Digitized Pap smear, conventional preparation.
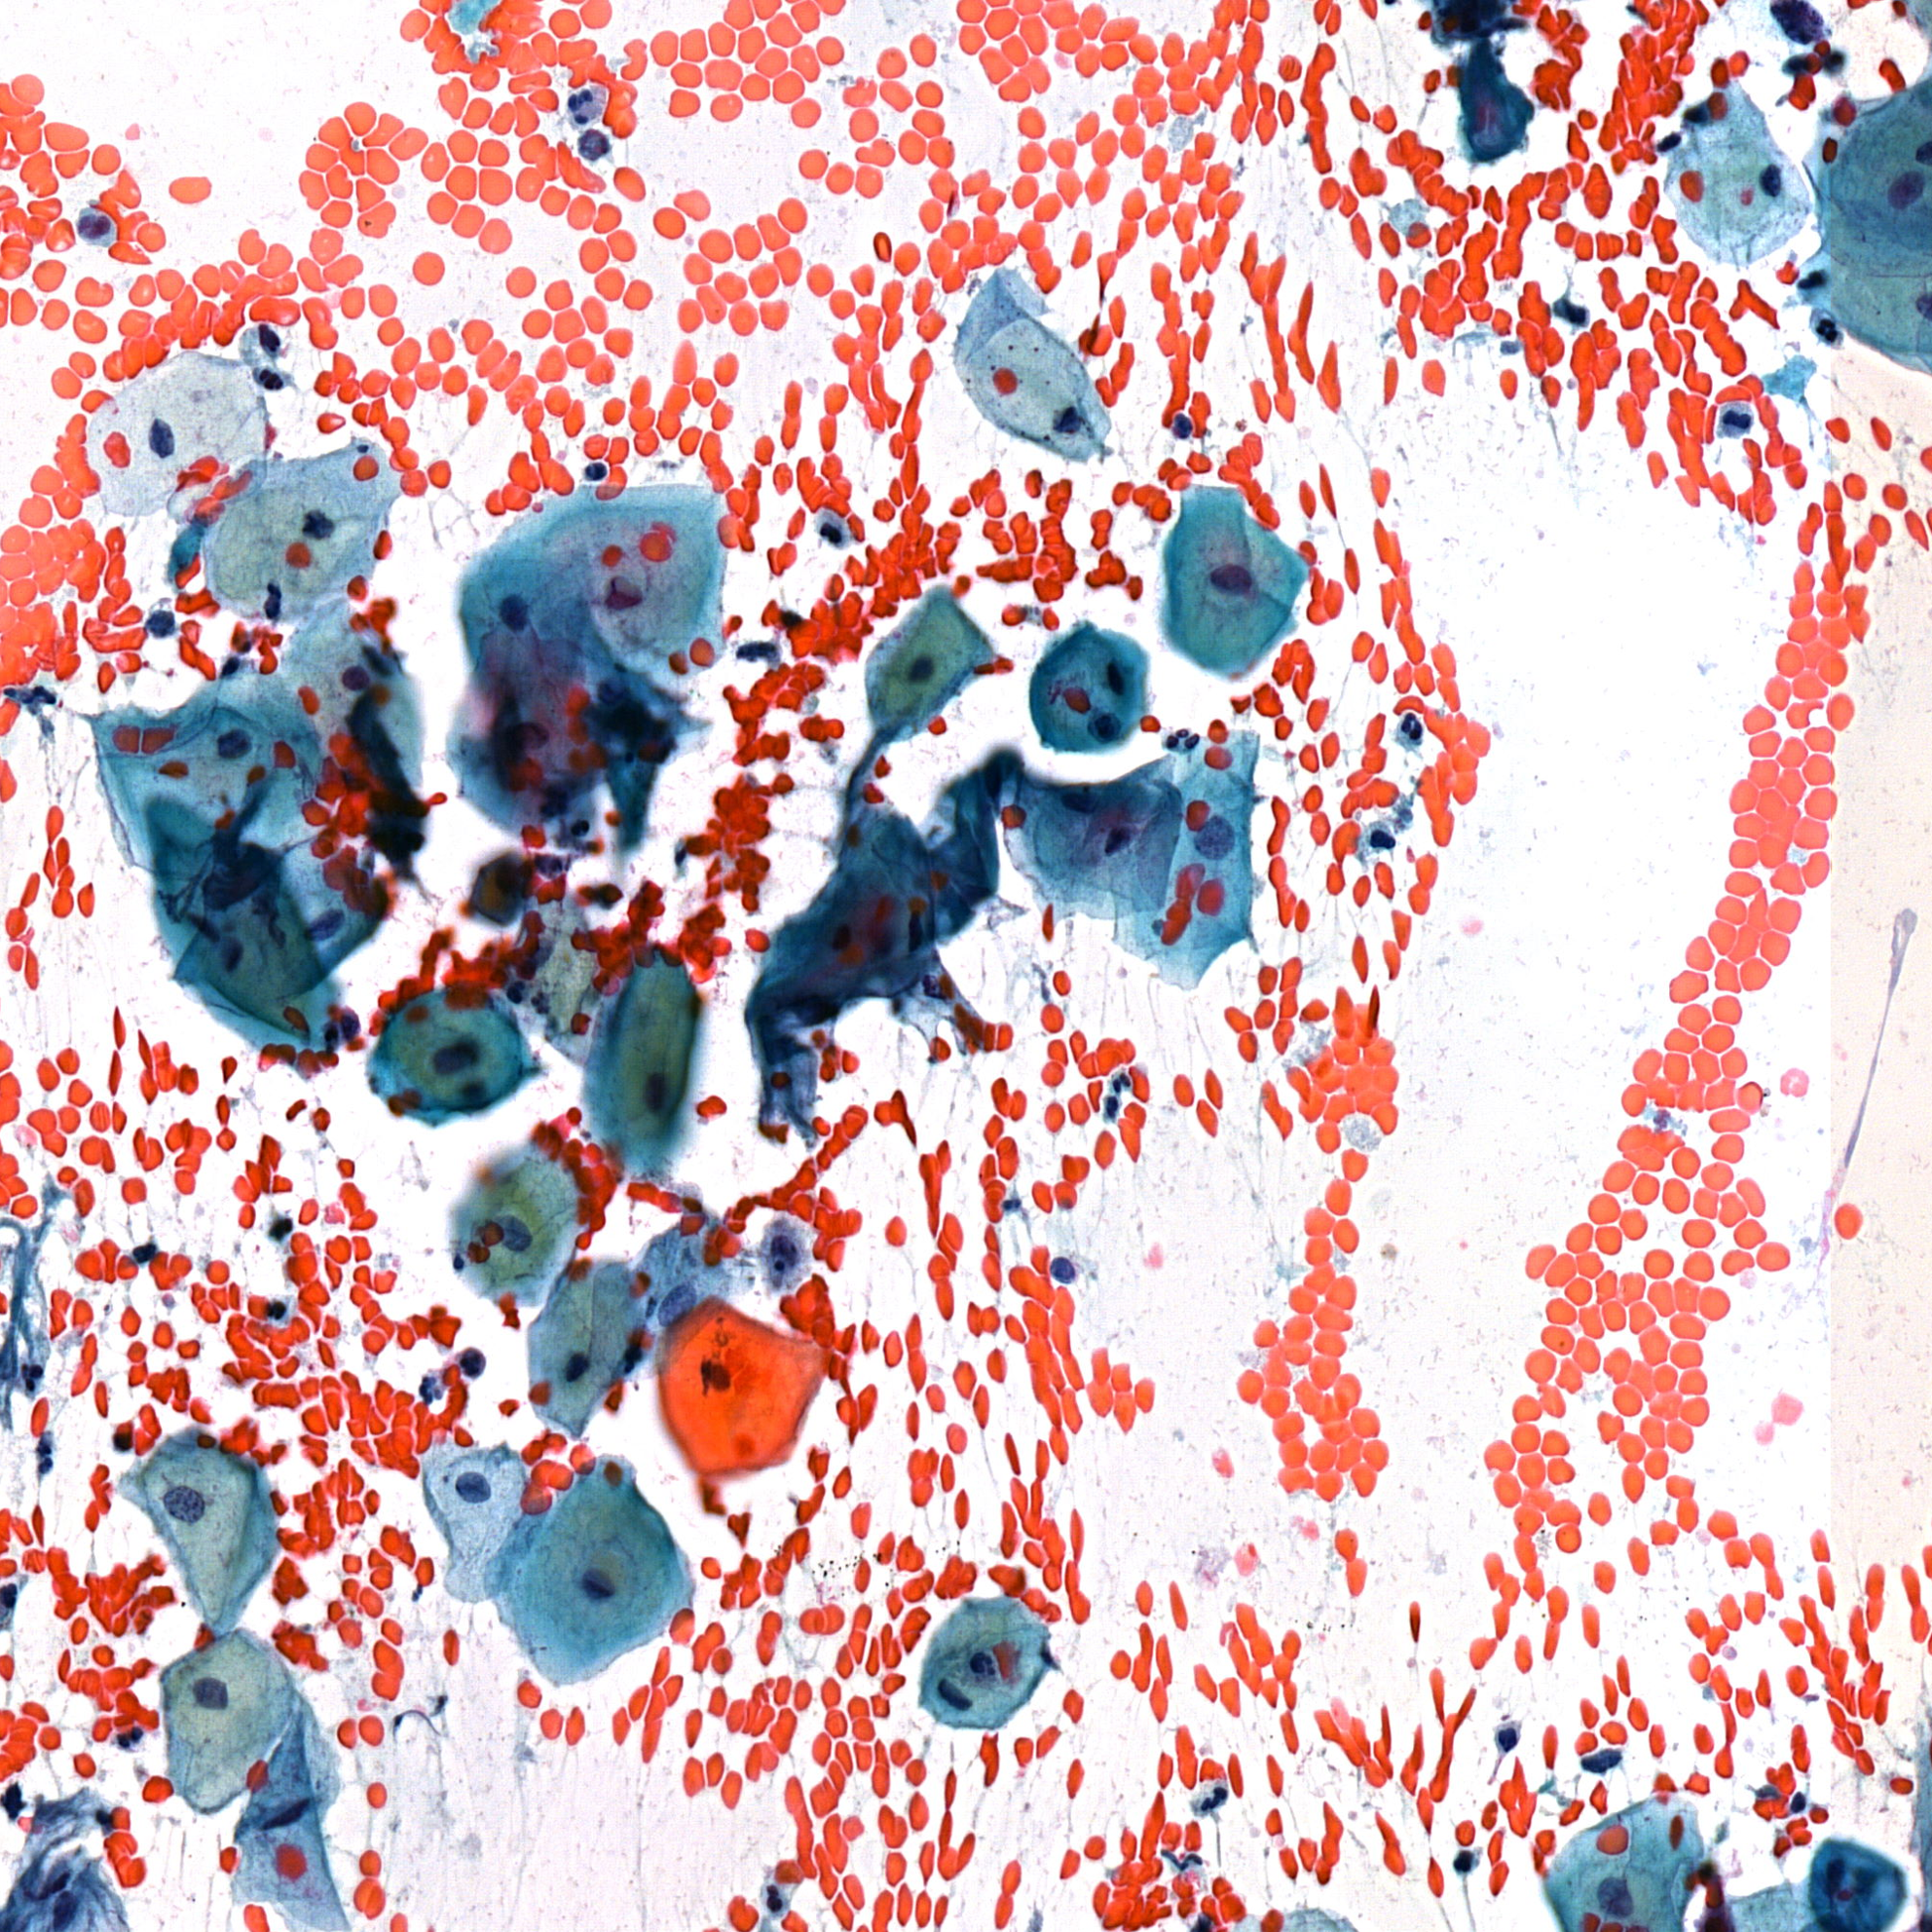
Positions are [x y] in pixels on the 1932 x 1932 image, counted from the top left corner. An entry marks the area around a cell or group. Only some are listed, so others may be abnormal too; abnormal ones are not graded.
Normal cells (NILM) at [1031 367]
Normal cells (NILM) at [1230 583]
Normal cells (NILM) at [587 661]
Normal cells (NILM) at [1088 693]
Normal cells (NILM) at [449 1065]
Normal cells (NILM) at [748 1398]
Abnormal cells (epithelial cell abnormality) at [211 1523]
Normal cells (NILM) at [497 1538]
Normal cells (NILM) at [1060 1590]
Normal cells (NILM) at [982 1672]
Normal cells (NILM) at [250 1745]
Normal cells (NILM) at [1631 1871]
Normal cells (NILM) at [1797 1888]